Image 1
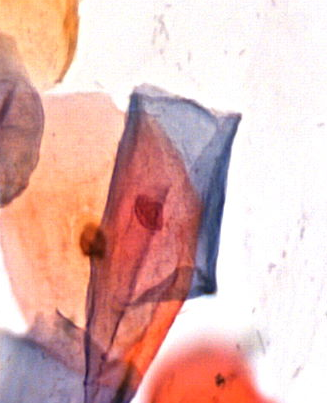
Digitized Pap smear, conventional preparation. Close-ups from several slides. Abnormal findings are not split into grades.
Normal, NILM.
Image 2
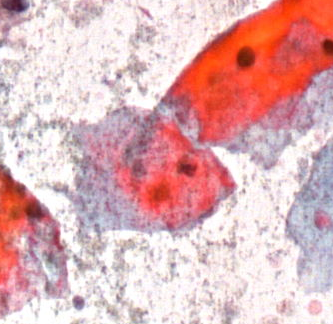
Normal, NILM.
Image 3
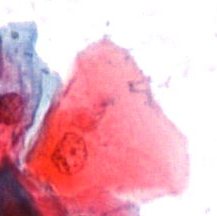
Classified as normal, NILM.
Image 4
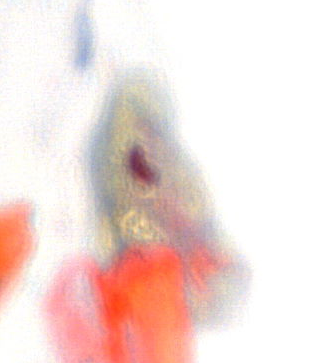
Classified as unsuitable for assessment.
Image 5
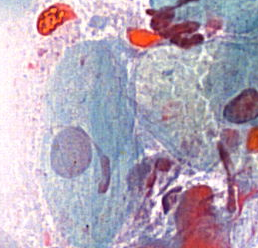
Read as epithelial cell abnormality.